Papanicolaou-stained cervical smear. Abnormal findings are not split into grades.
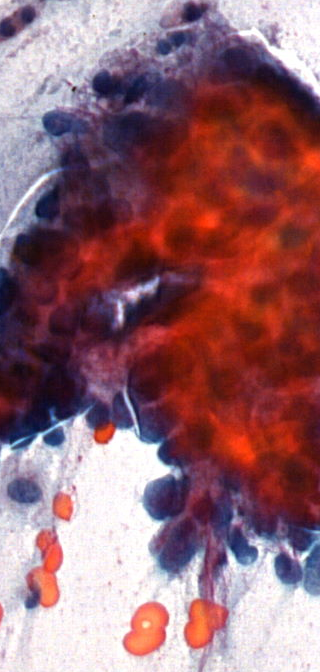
Classified as abnormal cells (epithelial cell abnormality).